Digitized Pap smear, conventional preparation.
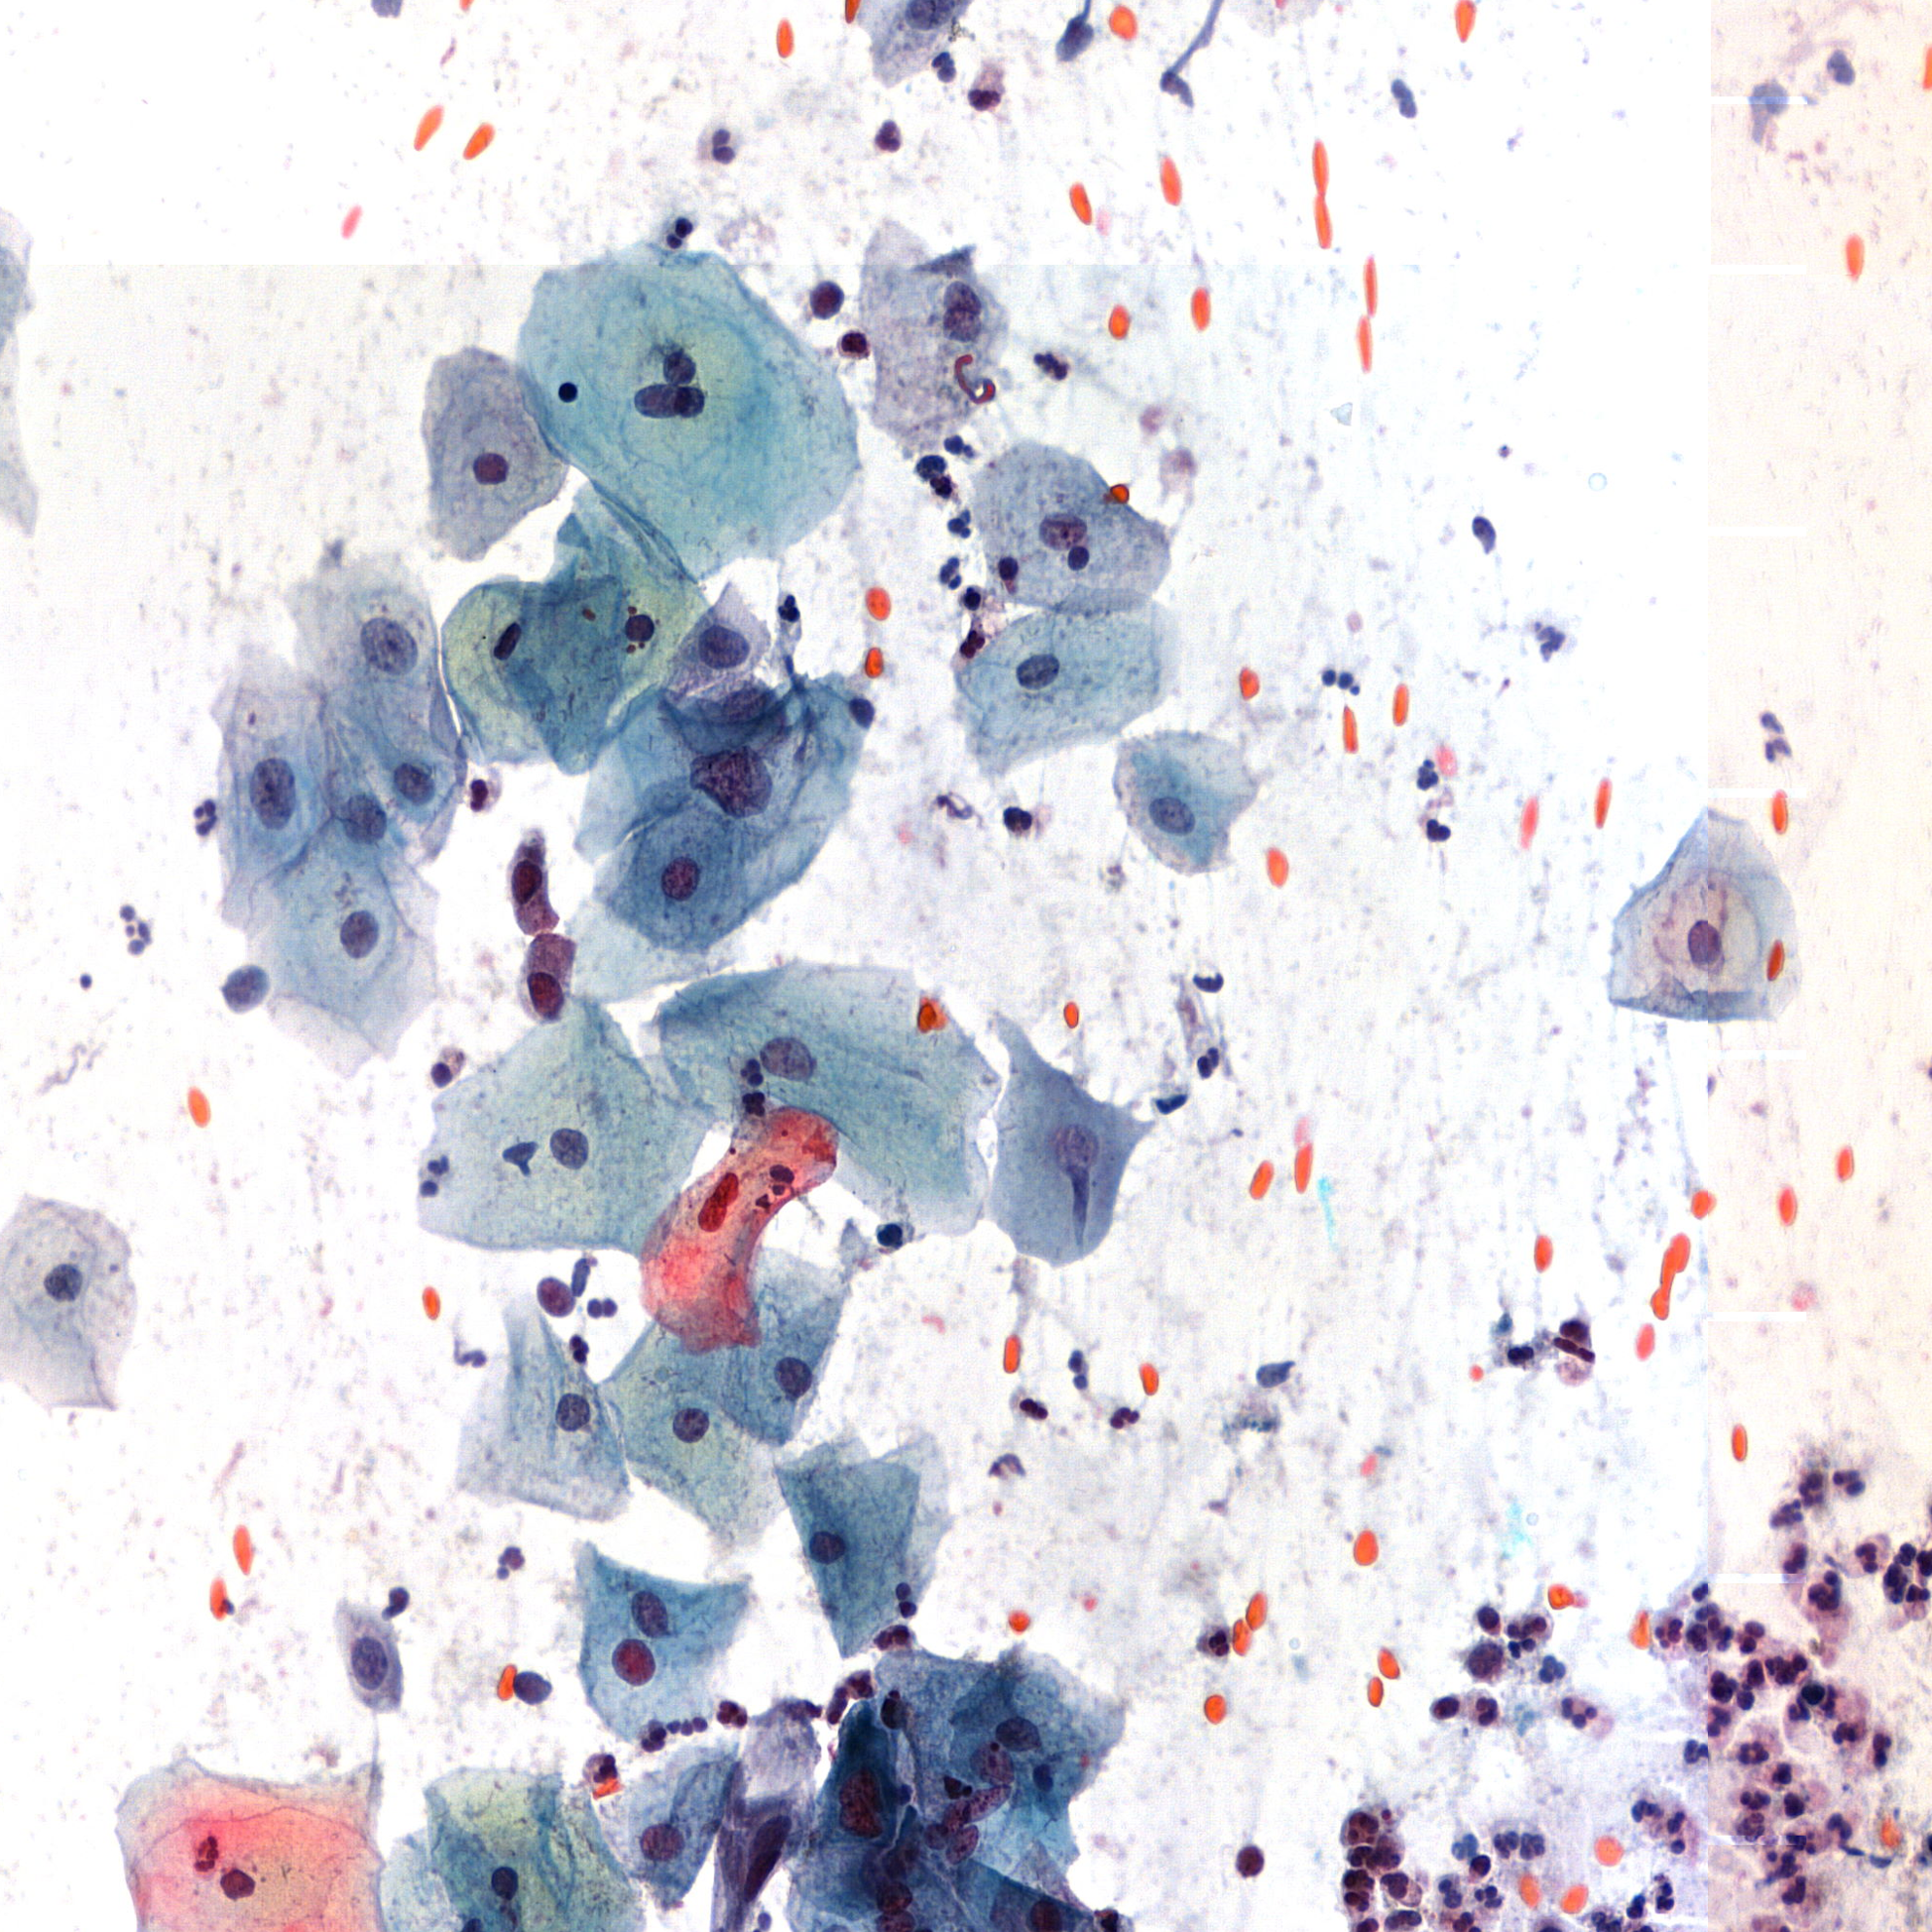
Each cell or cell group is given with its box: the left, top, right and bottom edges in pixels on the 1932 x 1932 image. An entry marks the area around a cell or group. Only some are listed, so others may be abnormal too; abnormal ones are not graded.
No epithelial abnormality (NILM) at left=905, top=971, right=1224, bottom=1351
No epithelial abnormality (NILM) at left=705, top=1366, right=1007, bottom=1735